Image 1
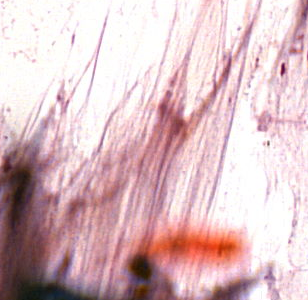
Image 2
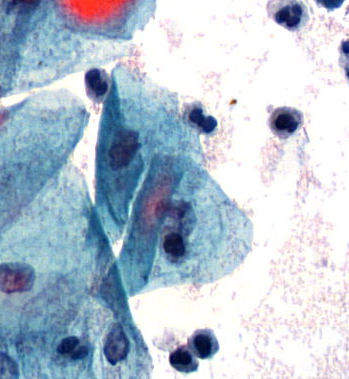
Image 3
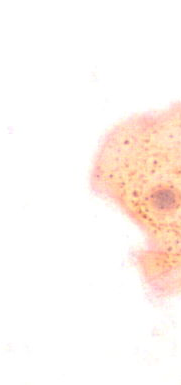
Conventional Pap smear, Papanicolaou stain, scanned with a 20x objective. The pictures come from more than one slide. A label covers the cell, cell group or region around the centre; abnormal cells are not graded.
{"image_1": "not interpretable", "image_2": "abnormal cells (epithelial cell abnormality)", "image_3": "not interpretable"}